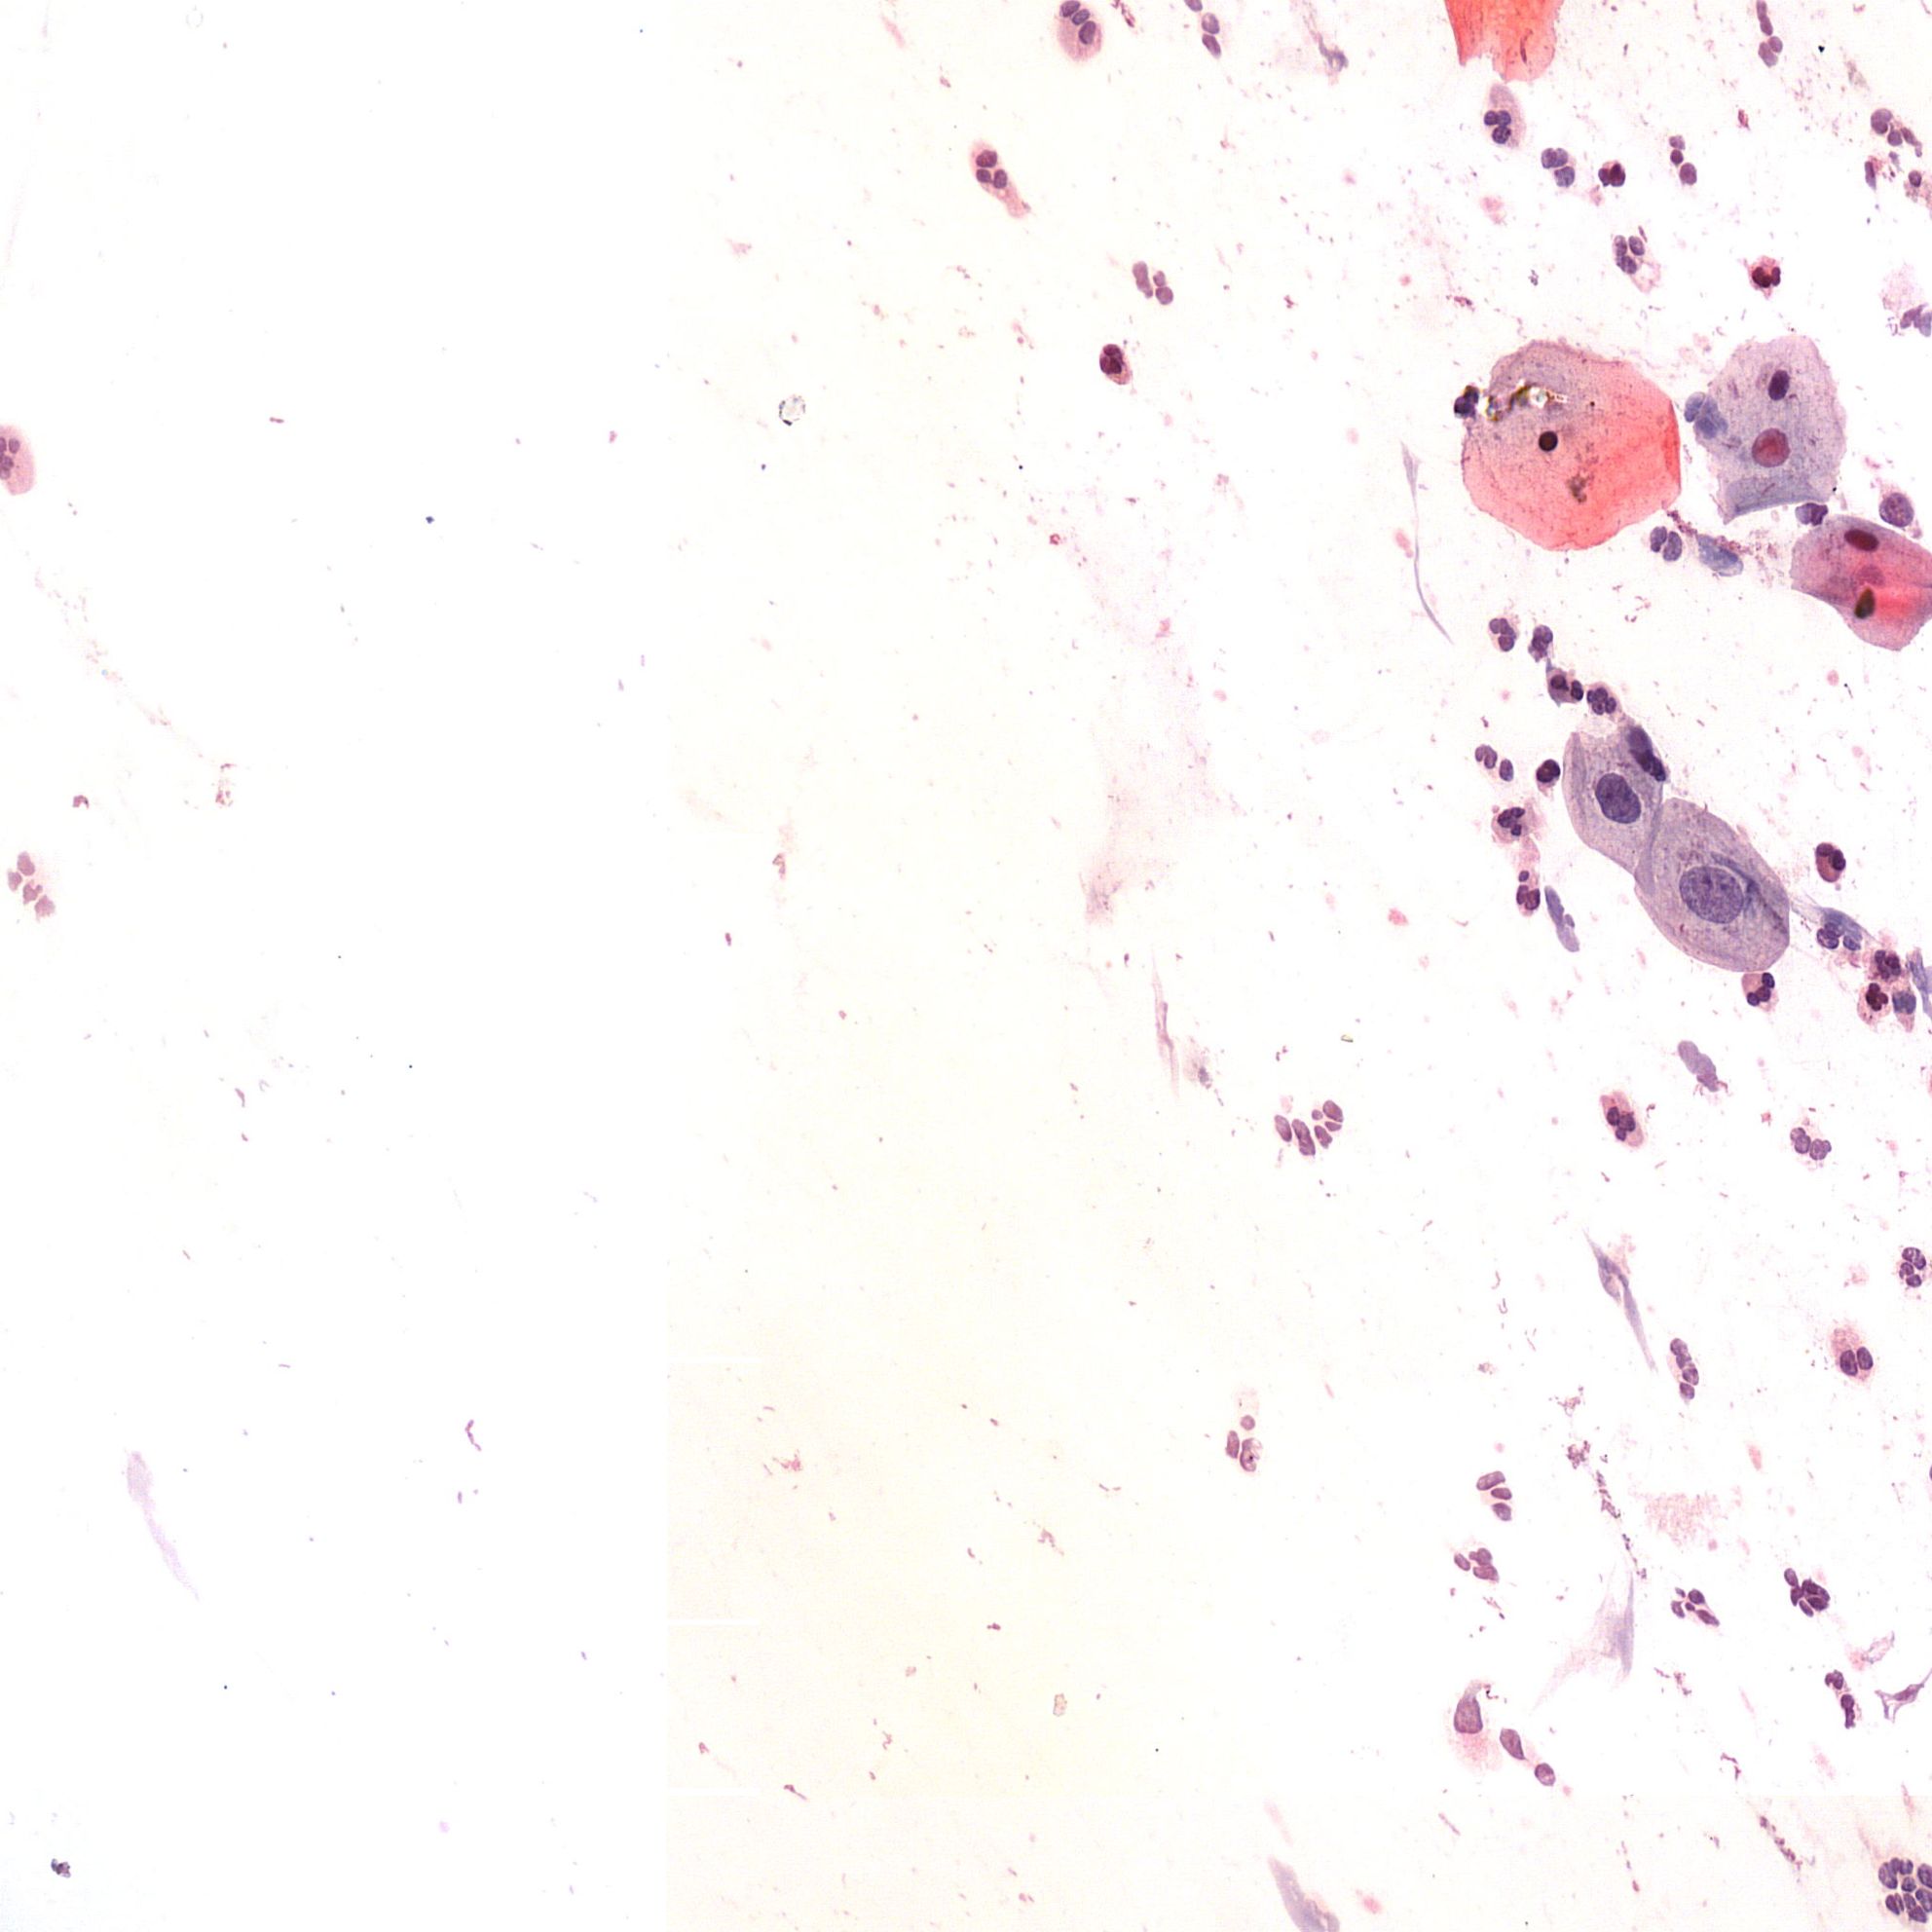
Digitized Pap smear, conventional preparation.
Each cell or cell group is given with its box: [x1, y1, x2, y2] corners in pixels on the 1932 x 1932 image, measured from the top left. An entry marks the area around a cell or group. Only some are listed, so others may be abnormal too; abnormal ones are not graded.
Abnormal epithelial cells at [1478, 636, 1884, 1067]